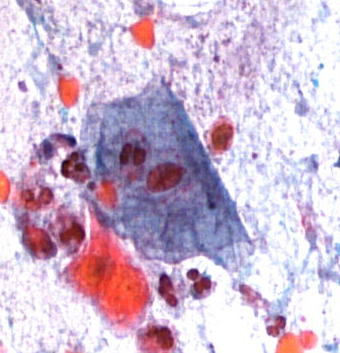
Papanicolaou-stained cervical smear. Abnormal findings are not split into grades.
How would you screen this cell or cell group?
Interpretation: normal, NILM.